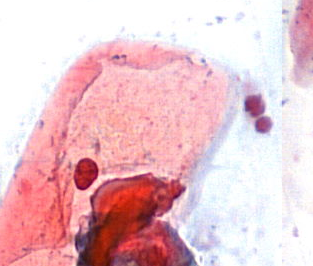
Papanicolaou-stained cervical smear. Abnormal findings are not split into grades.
Screening result: normal, NILM